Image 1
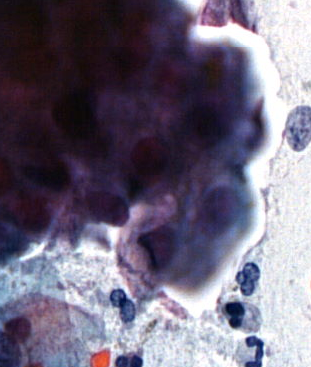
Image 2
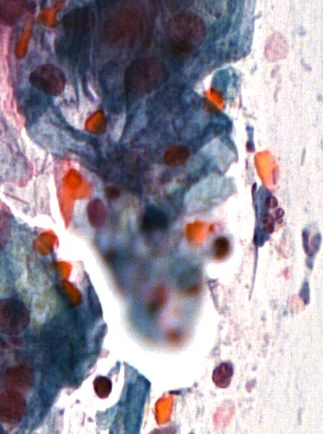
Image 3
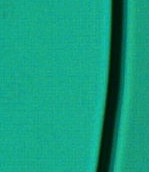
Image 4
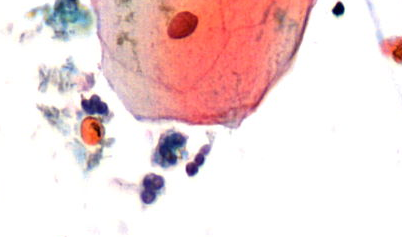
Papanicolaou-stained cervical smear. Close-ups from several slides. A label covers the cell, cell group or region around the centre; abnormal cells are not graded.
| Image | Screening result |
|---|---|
| 1 | abnormal epithelial cells |
| 2 | not suitable for evaluation |
| 3 | not suitable for evaluation |
| 4 | normal, NILM |